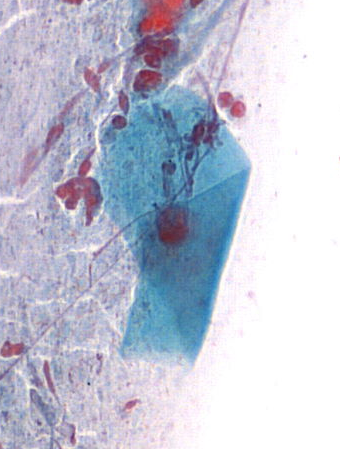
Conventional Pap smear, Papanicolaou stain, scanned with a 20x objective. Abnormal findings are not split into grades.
{"screening_result": "normal cells (NILM)"}